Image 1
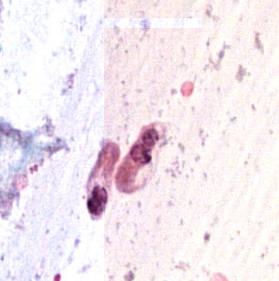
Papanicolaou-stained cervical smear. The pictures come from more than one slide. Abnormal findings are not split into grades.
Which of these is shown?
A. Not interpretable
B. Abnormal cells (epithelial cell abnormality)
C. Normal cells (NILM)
A. Not interpretable
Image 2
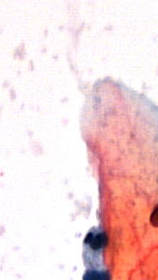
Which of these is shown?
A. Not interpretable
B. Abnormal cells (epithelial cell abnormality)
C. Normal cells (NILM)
A. Not interpretable
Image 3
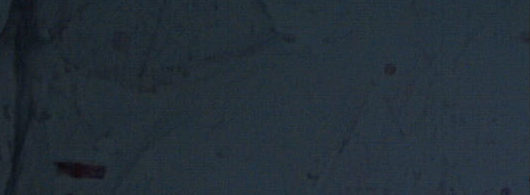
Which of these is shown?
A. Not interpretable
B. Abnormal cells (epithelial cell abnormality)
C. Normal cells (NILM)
A. Not interpretable